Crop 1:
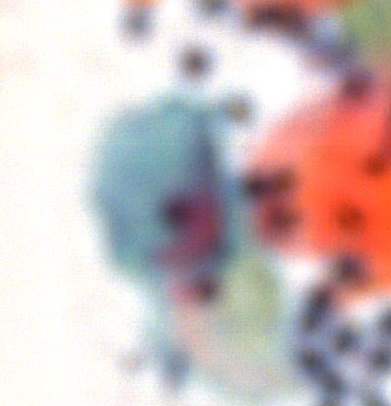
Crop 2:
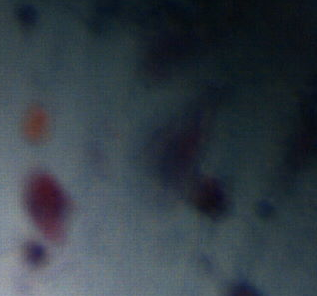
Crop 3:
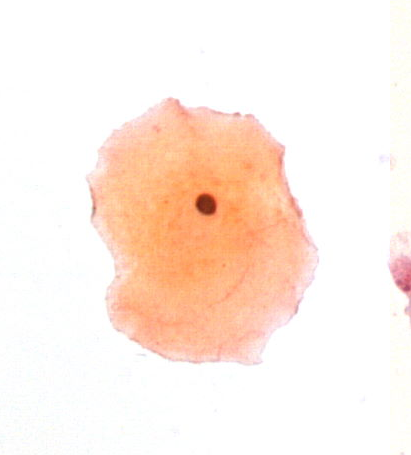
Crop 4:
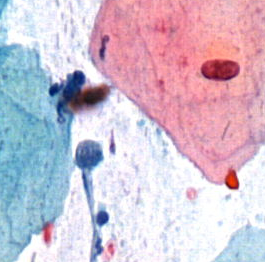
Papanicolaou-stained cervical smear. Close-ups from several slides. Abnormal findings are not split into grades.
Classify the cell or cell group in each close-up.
Crop 1: not suitable for evaluation
Crop 2: not suitable for evaluation
Crop 3: no epithelial abnormality (NILM)
Crop 4: no epithelial abnormality (NILM)